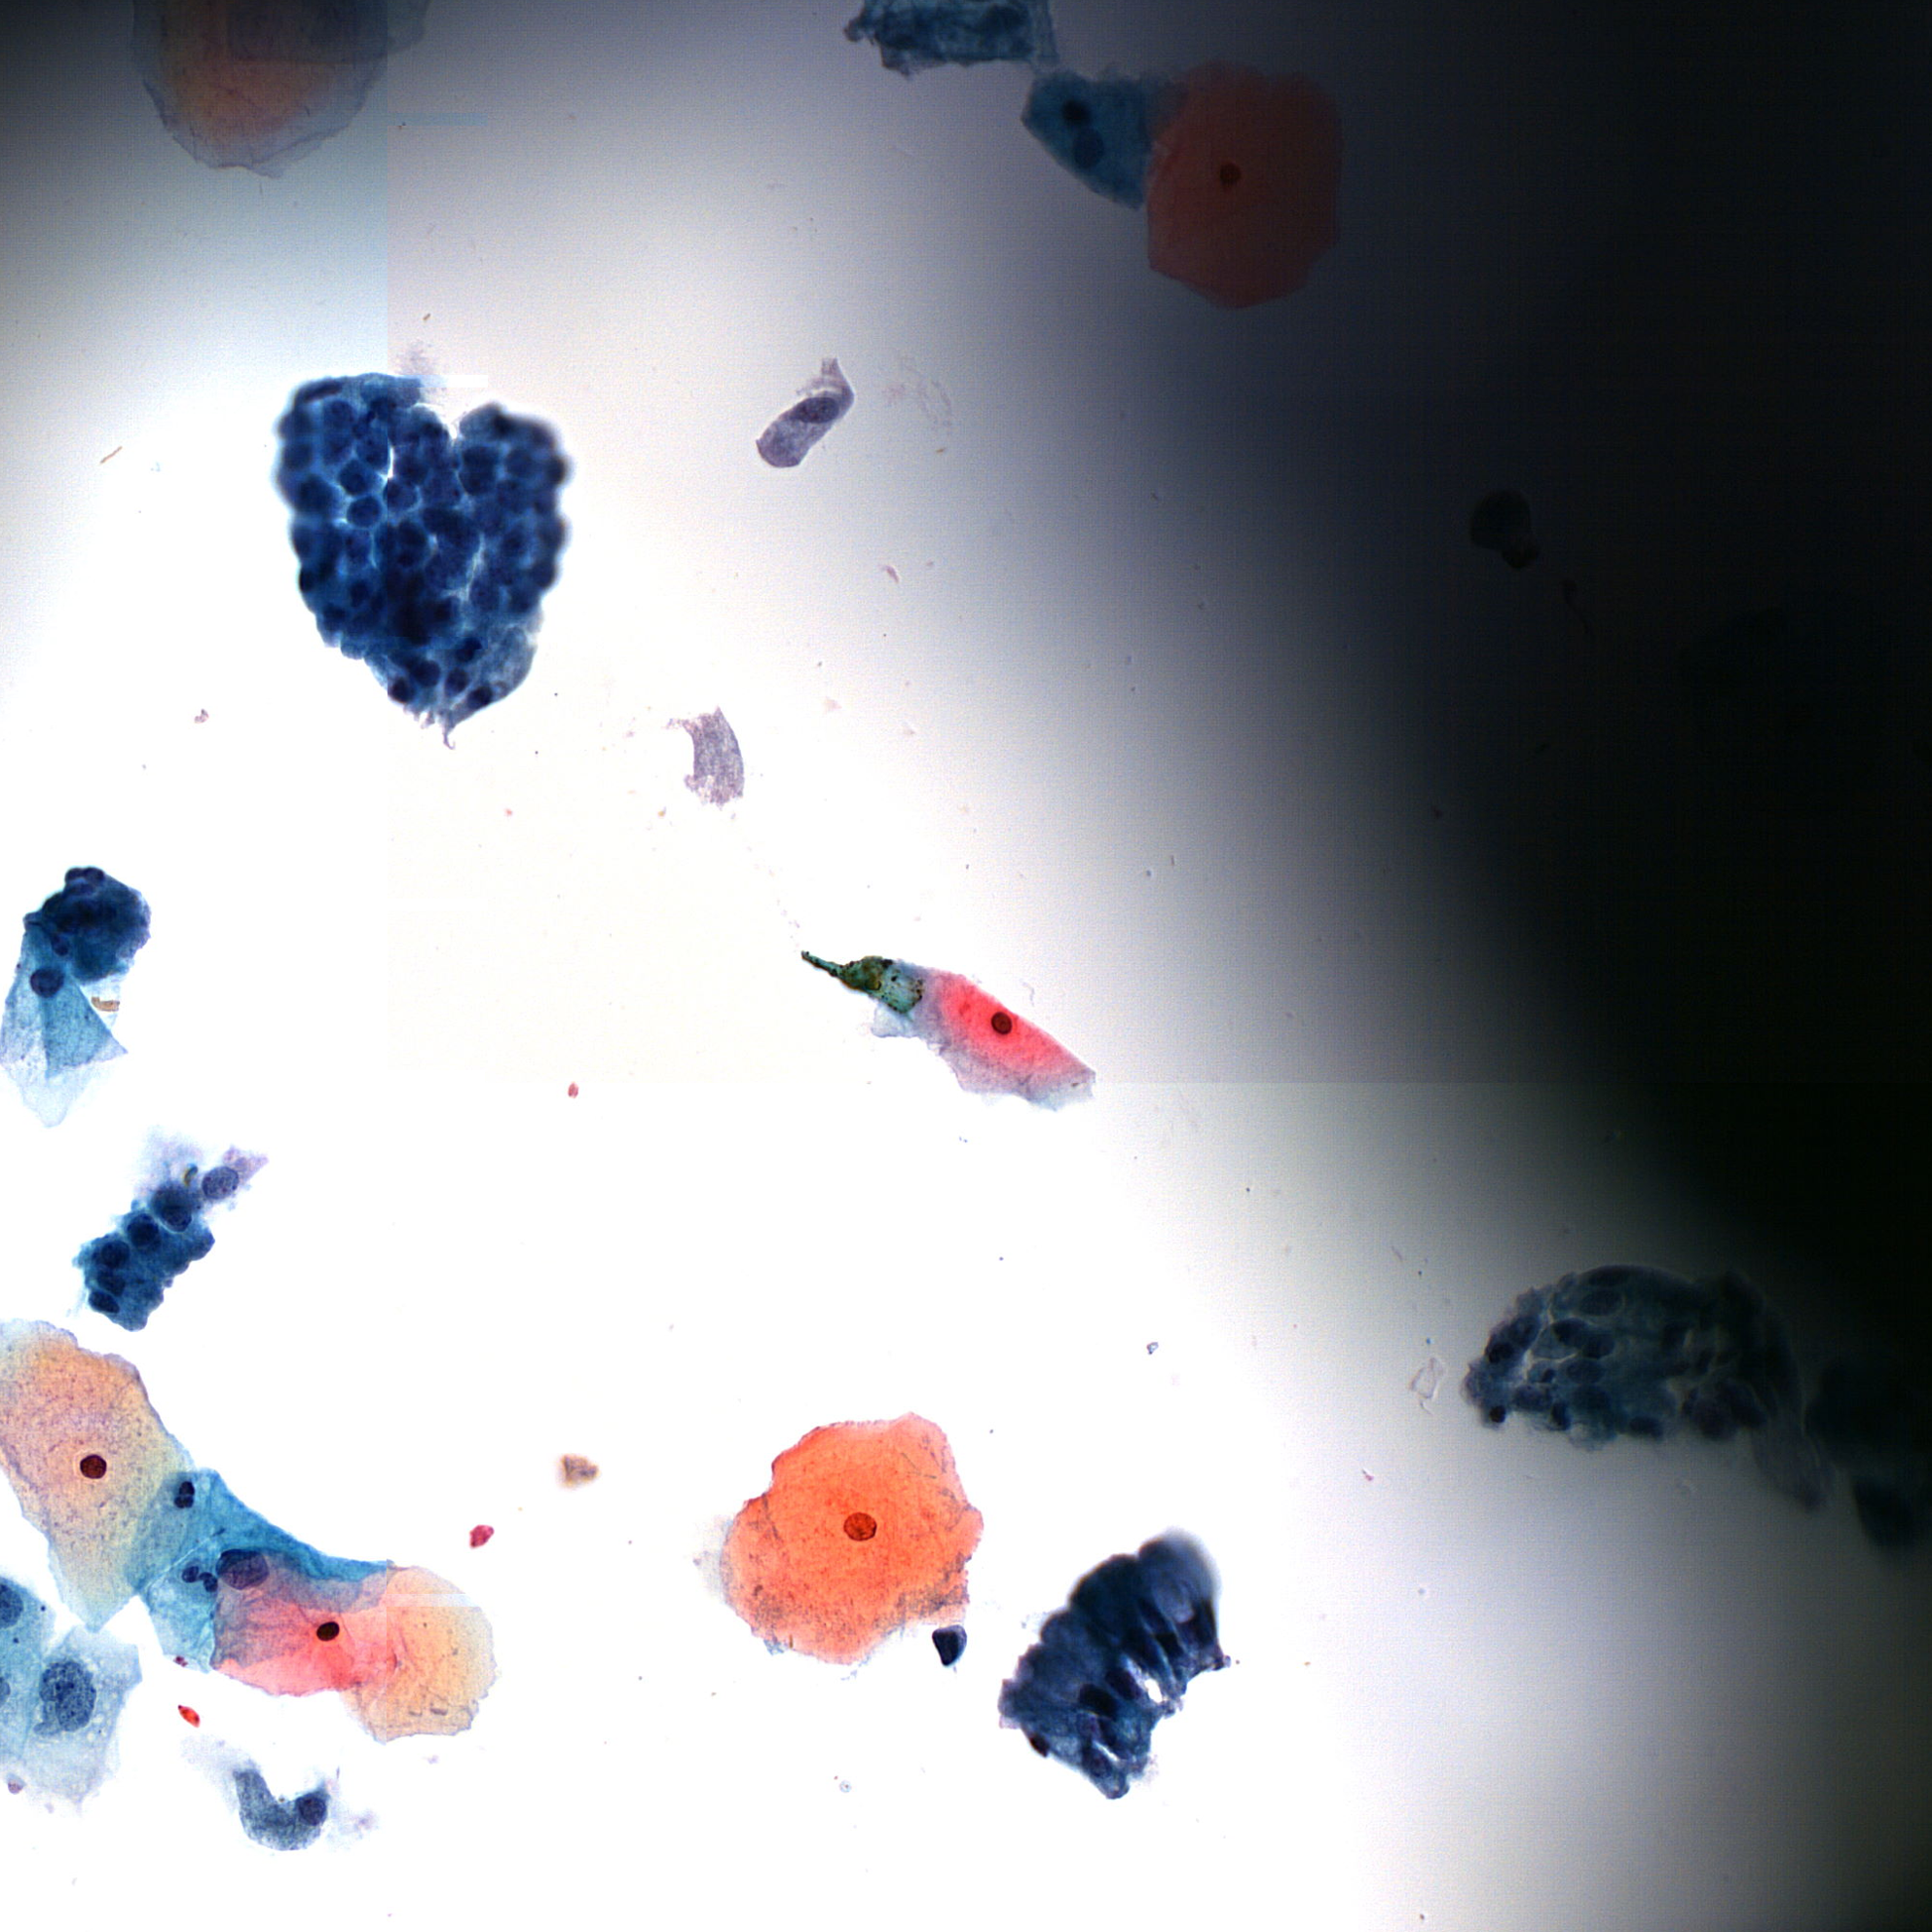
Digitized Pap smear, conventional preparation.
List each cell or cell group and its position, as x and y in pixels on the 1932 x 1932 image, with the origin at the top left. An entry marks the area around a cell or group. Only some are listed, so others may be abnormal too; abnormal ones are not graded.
No epithelial abnormality (NILM): x=419, y=545; x=967, y=1036; x=139, y=1253; x=75, y=1436; x=855, y=1540; x=1120, y=1658